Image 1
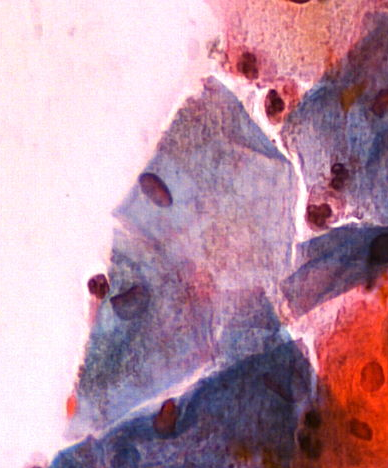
Conventional Pap smear, Papanicolaou stain, scanned with a 20x objective.
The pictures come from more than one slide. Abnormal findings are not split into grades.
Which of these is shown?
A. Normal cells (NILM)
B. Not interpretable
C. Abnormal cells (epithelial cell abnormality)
A. Normal cells (NILM)
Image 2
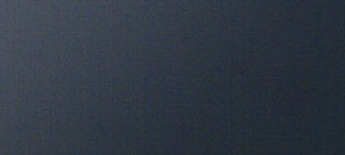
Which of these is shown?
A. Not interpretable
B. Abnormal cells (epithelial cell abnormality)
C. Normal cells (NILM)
A. Not interpretable
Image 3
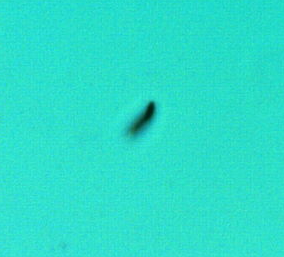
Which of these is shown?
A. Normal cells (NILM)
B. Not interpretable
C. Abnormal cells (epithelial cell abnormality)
B. Not interpretable